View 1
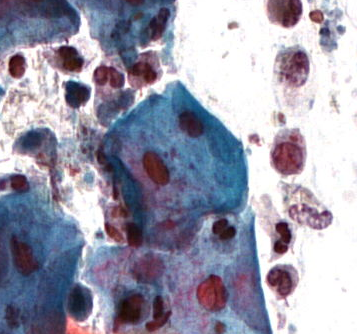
Digitized Pap smear, conventional preparation.
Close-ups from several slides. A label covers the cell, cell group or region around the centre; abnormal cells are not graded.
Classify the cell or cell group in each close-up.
Interpretation: normal cells (NILM).
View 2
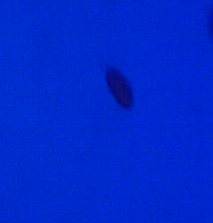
Read as unsuitable for assessment.
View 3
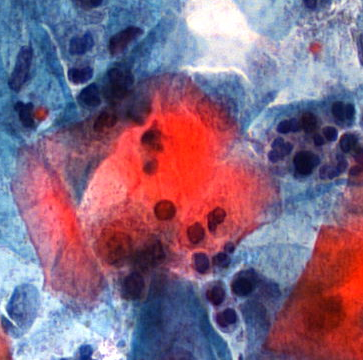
Interpretation: normal cells (NILM).
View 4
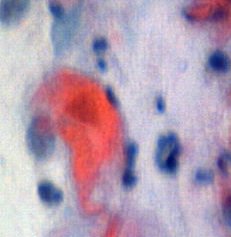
Classified as unsuitable for assessment.
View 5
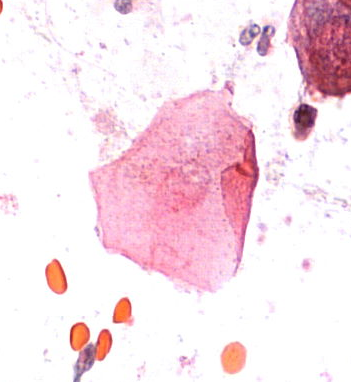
Seen here: unsuitable for assessment.